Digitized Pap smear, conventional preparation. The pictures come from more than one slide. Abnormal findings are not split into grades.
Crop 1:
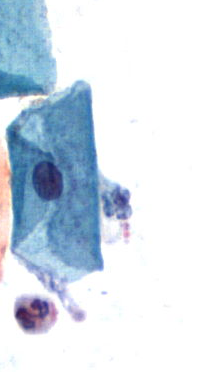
Read as unsuitable for assessment.
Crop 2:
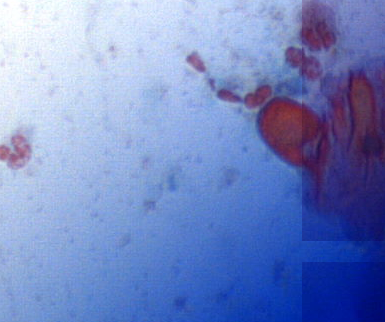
Unsuitable for assessment.
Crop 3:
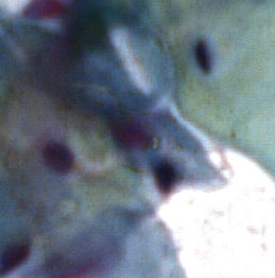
Seen here: unsuitable for assessment.
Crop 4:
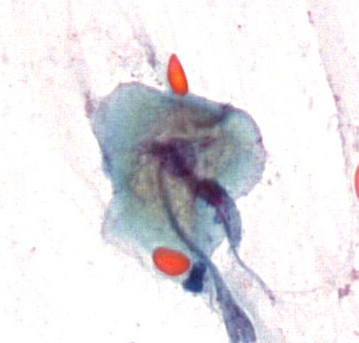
Read as no epithelial abnormality (NILM).
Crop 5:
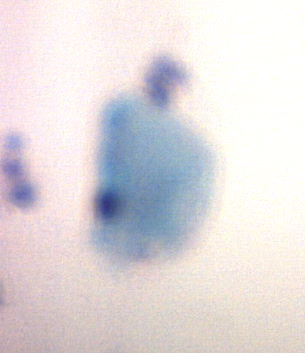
Seen here: unsuitable for assessment.